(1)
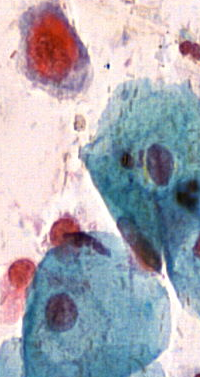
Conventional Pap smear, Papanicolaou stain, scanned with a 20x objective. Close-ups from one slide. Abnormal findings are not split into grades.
Normal cells (NILM).
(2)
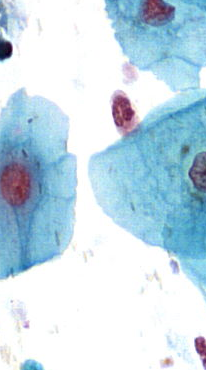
Seen here: normal cells (NILM).
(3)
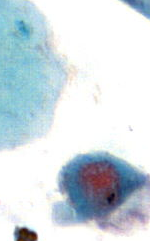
Normal cells (NILM).
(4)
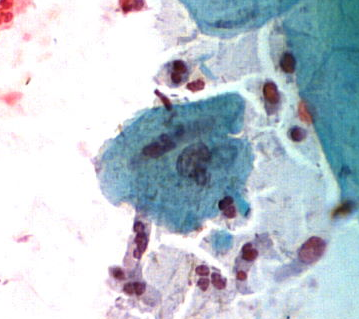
Normal cells (NILM).
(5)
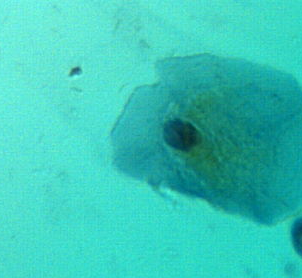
Seen here: normal cells (NILM).
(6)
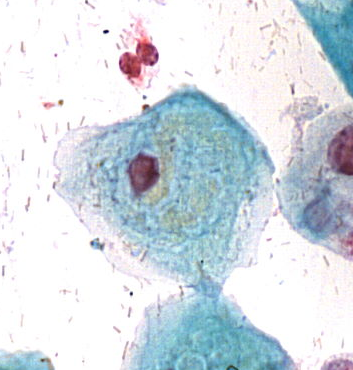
Seen here: normal cells (NILM).
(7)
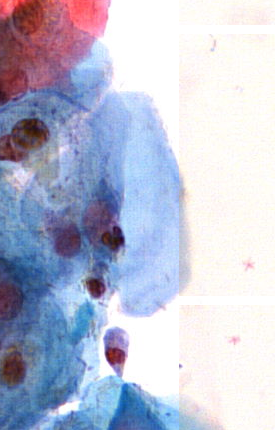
Classified as normal cells (NILM).
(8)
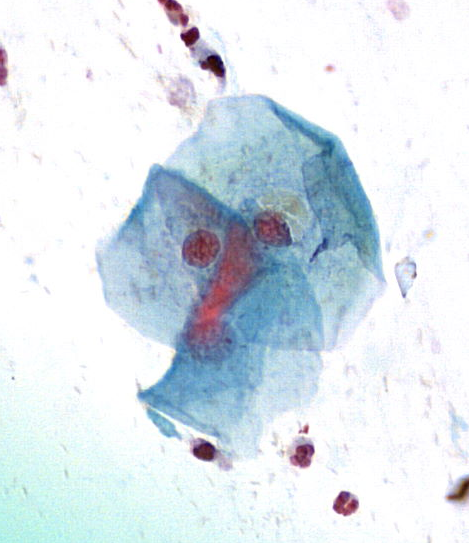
Interpretation: normal cells (NILM).